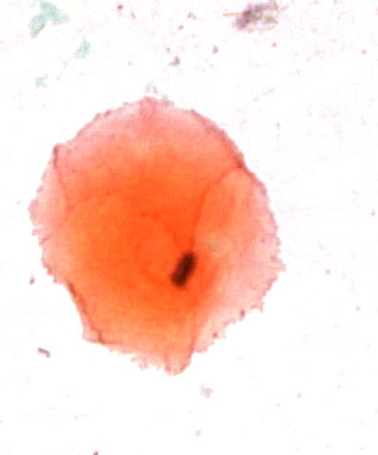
Digitized Pap smear, conventional preparation.
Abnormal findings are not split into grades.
Screening result: no epithelial abnormality (NILM)